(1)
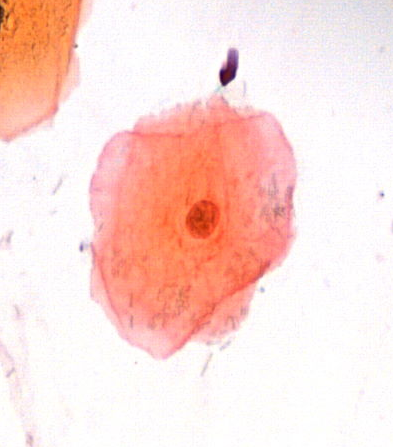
Cervical cytology (conventional smear), Papanicolaou stain.
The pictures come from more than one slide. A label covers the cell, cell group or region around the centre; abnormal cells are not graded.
Read as normal cells (NILM).
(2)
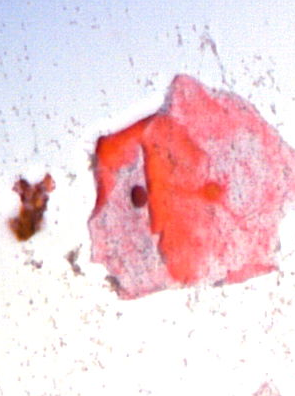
Interpretation: normal cells (NILM).
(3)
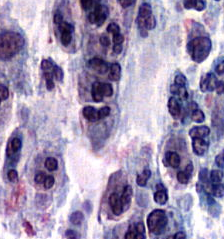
Not suitable for evaluation.
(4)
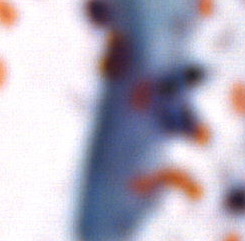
Not suitable for evaluation.
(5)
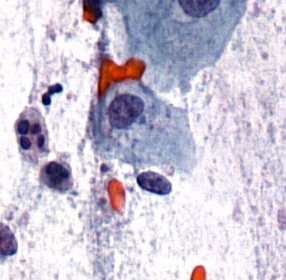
Classified as normal cells (NILM).
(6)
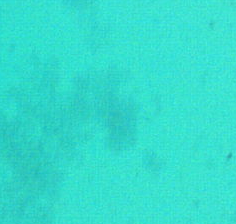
Read as not suitable for evaluation.